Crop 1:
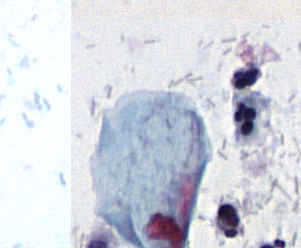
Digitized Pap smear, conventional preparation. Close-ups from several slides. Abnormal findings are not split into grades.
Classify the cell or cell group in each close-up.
Read as not interpretable.
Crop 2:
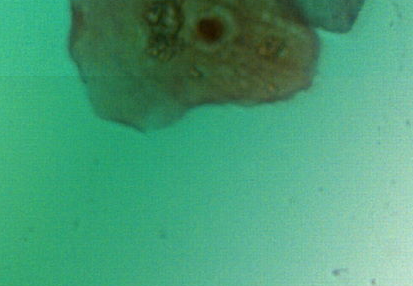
Classified as not interpretable.
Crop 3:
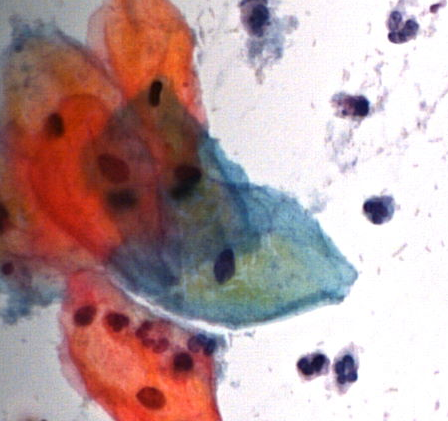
Classified as normal cells (NILM).
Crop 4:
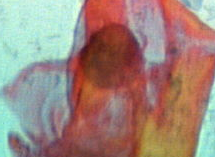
Classified as not interpretable.
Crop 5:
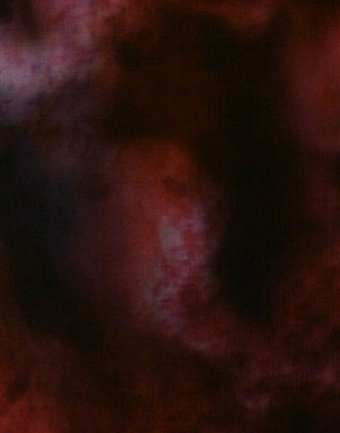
Not interpretable.